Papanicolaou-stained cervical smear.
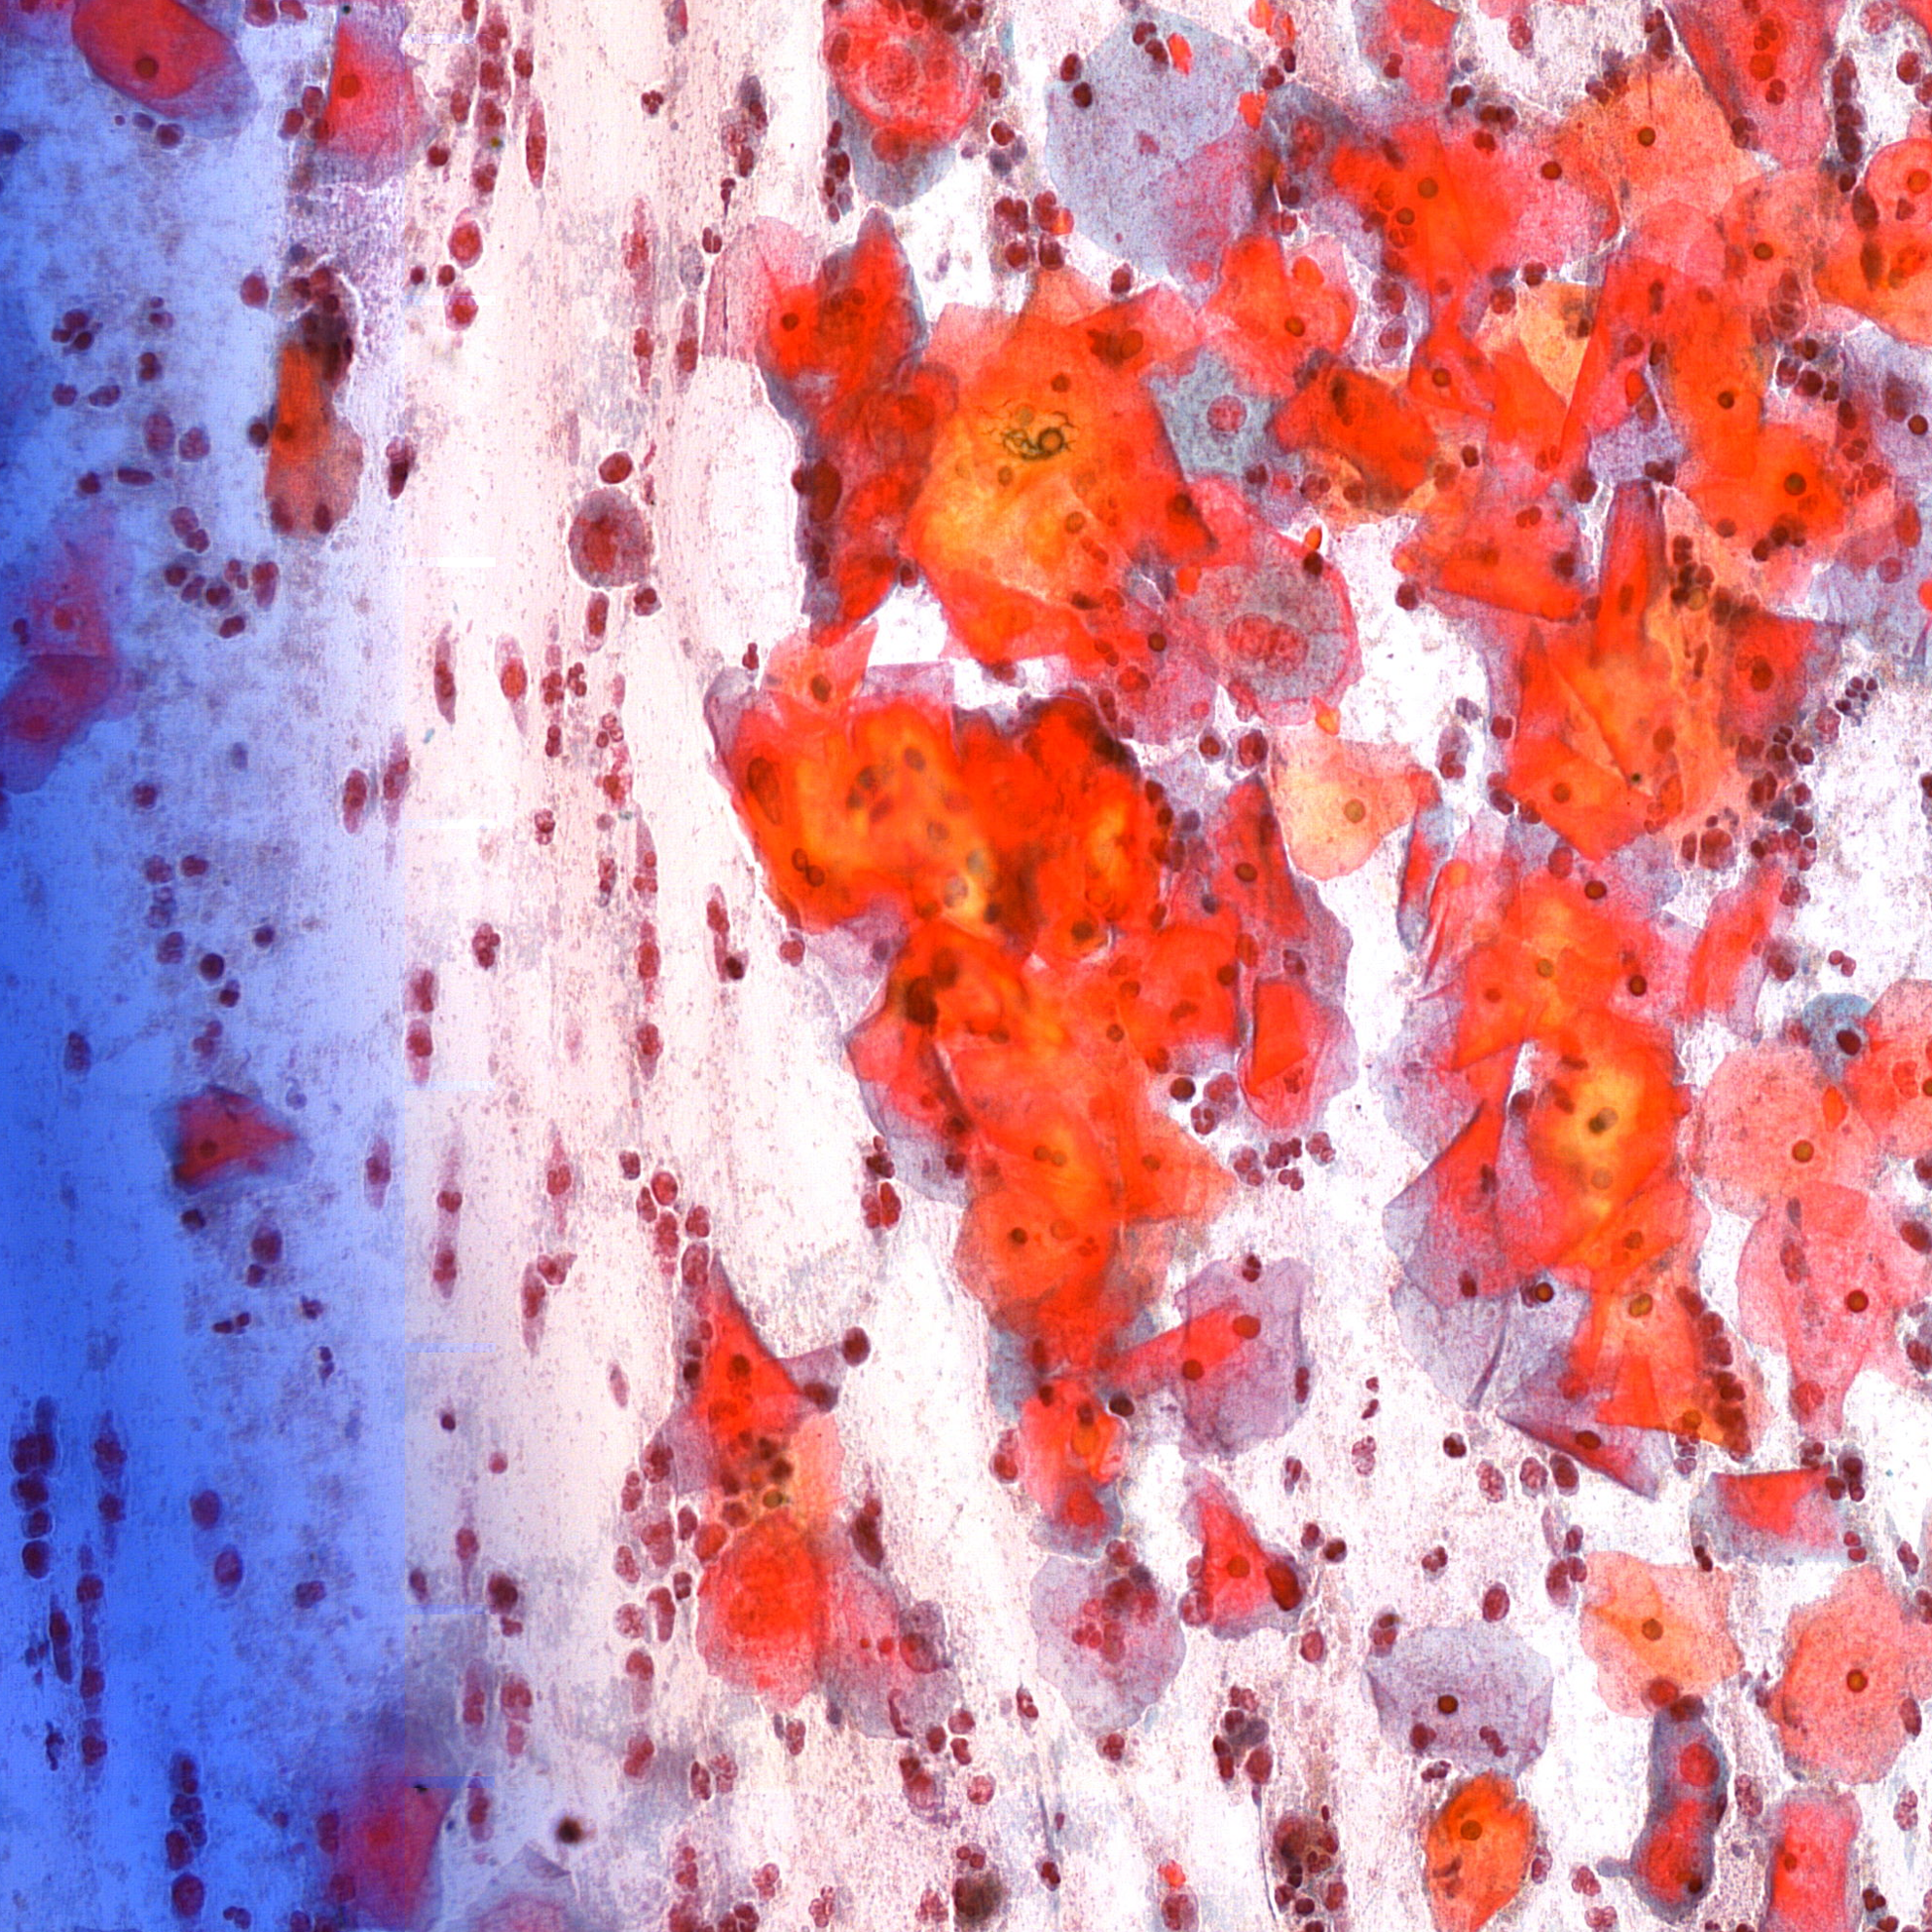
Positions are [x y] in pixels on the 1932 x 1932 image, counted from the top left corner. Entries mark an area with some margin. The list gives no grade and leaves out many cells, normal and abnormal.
Negative for intraepithelial lesion or malignancy (NILM): [227 17]; [1760 56]; [1918 622]; [1893 1063]; [1252 1375]; [1246 1562]; [1841 1700]